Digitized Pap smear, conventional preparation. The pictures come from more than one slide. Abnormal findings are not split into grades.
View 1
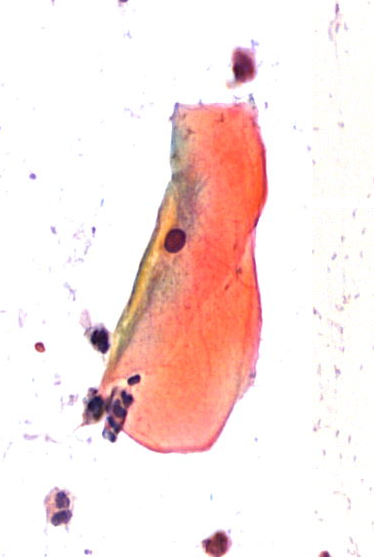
{"screening_result": "normal cells (NILM)"}
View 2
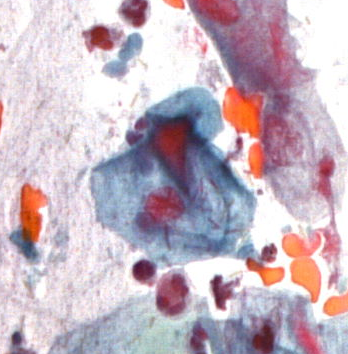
{"screening_result": "not interpretable"}
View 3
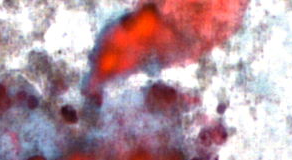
{"screening_result": "not interpretable"}
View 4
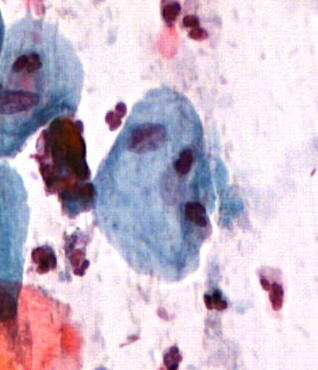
{"screening_result": "normal cells (NILM)"}
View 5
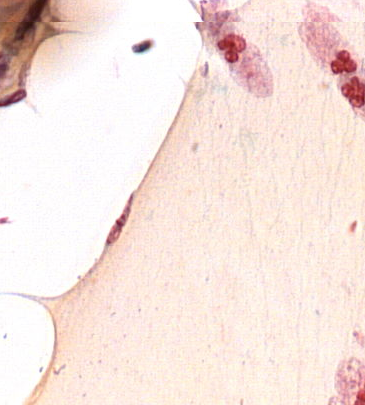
{"screening_result": "abnormal cells (epithelial cell abnormality)"}
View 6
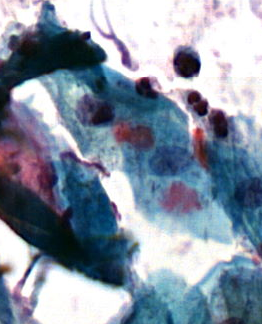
{"screening_result": "abnormal cells (epithelial cell abnormality)"}